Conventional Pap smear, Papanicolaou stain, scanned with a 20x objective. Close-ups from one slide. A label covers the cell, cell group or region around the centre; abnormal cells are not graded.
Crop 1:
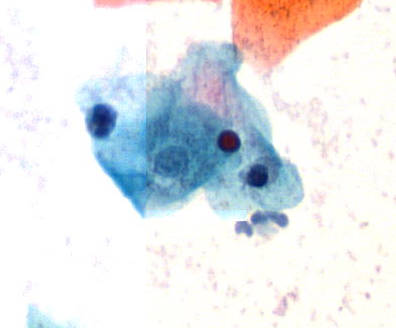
Negative for intraepithelial lesion or malignancy (NILM).
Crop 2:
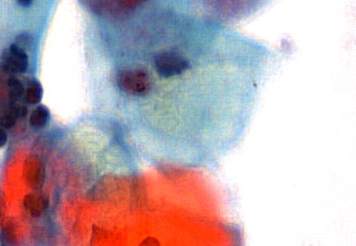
Classified as negative for intraepithelial lesion or malignancy (NILM).